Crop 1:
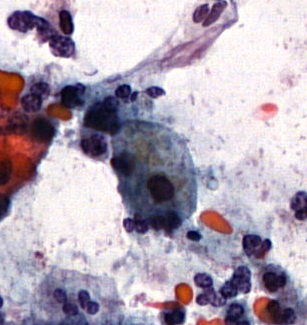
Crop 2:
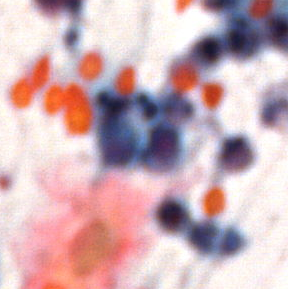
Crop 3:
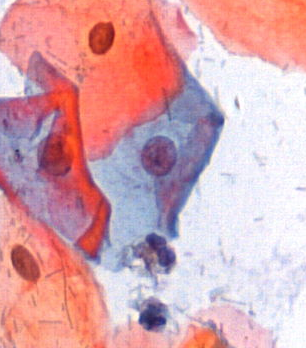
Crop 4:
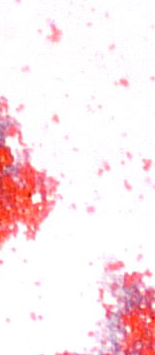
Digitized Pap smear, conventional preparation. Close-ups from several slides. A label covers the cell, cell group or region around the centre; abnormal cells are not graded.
Crop 1: normal, NILM
Crop 2: not interpretable
Crop 3: normal, NILM
Crop 4: not interpretable